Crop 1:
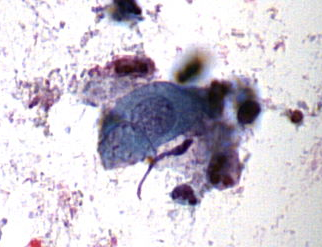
Digitized Pap smear, conventional preparation.
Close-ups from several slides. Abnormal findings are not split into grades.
Interpretation: normal, NILM.
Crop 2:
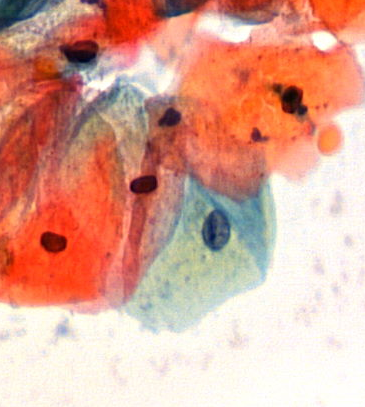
Classified as normal, NILM.
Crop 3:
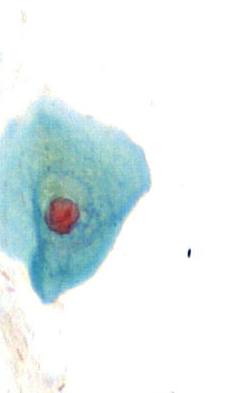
Classified as normal, NILM.
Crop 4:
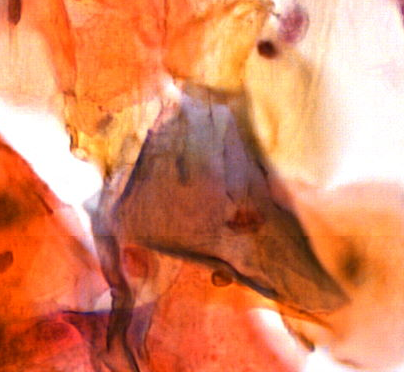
Seen here: normal, NILM.
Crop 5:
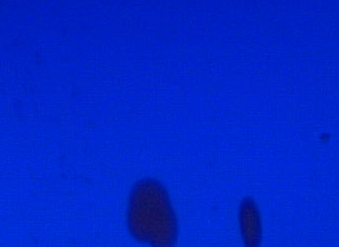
Not interpretable.